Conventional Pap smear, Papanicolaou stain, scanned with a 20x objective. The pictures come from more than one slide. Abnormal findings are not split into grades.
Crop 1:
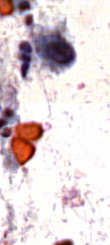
Unsuitable for assessment.
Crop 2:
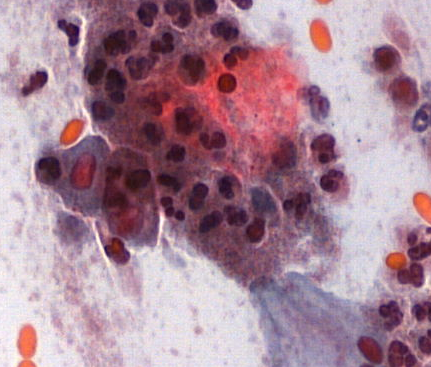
Read as unsuitable for assessment.
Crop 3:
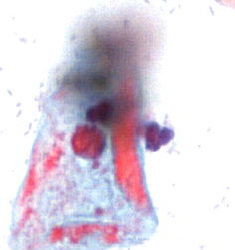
Classified as no epithelial abnormality (NILM).
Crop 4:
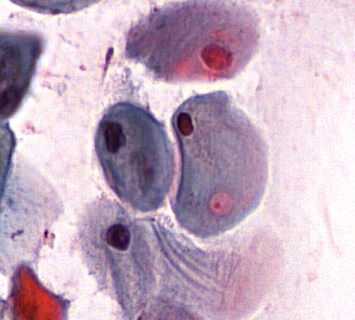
Interpretation: no epithelial abnormality (NILM).
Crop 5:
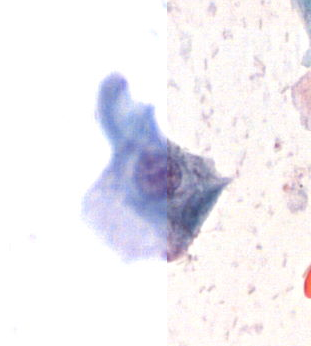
No epithelial abnormality (NILM).
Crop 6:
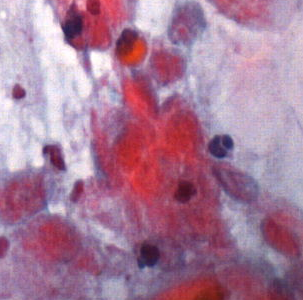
Interpretation: unsuitable for assessment.